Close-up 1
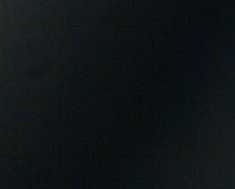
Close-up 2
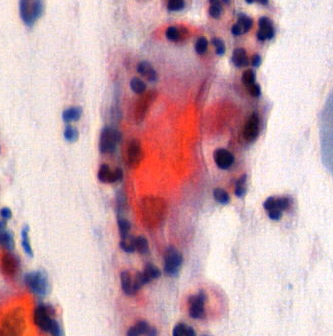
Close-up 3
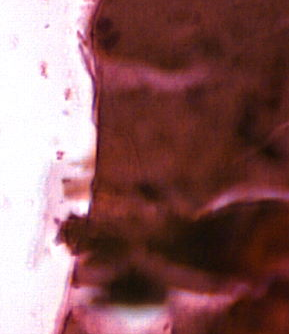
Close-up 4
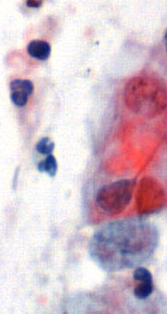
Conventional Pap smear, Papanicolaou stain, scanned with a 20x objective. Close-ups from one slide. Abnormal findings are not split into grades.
Close-up 1: not interpretable
Close-up 2: not interpretable
Close-up 3: not interpretable
Close-up 4: not interpretable